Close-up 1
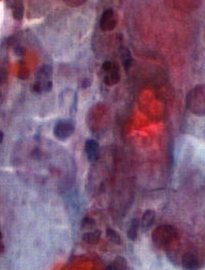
Digitized Pap smear, conventional preparation.
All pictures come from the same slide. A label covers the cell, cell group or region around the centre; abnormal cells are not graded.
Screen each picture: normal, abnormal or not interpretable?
Classified as not suitable for evaluation.
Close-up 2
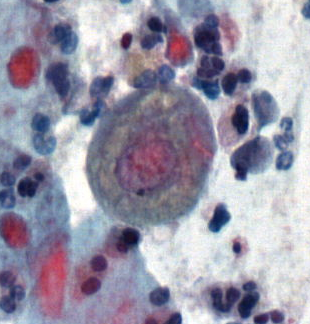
Not suitable for evaluation.
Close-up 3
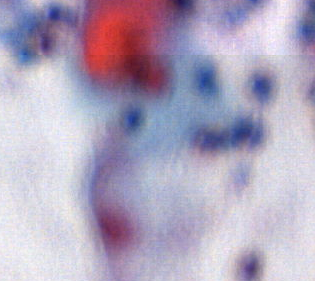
Interpretation: not suitable for evaluation.